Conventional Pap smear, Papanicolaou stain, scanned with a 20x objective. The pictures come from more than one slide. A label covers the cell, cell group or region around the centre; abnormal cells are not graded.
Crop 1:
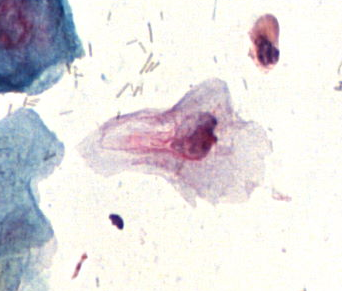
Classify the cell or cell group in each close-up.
Interpretation: abnormal cells (epithelial cell abnormality).
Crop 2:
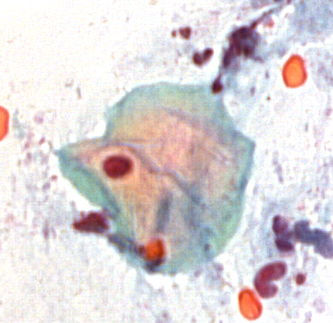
Read as negative for intraepithelial lesion or malignancy (NILM).
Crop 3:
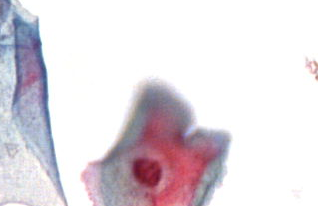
Interpretation: not suitable for evaluation.
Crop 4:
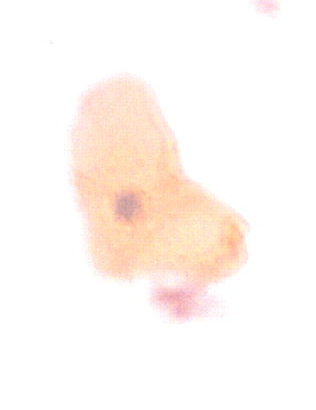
Not suitable for evaluation.
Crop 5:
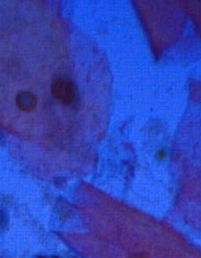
Read as not suitable for evaluation.
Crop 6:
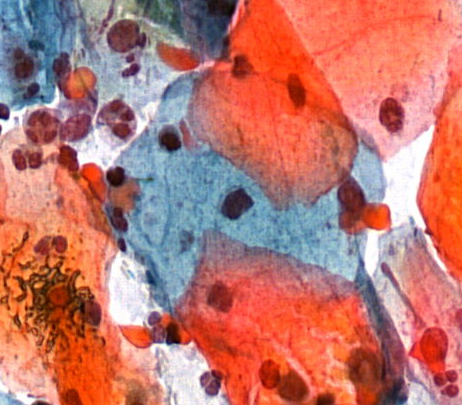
Interpretation: negative for intraepithelial lesion or malignancy (NILM).